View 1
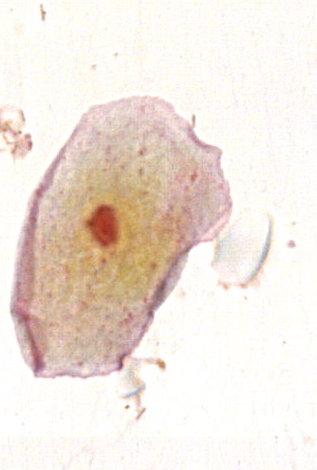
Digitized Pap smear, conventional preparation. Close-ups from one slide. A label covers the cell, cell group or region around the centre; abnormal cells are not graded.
Normal cells (NILM).
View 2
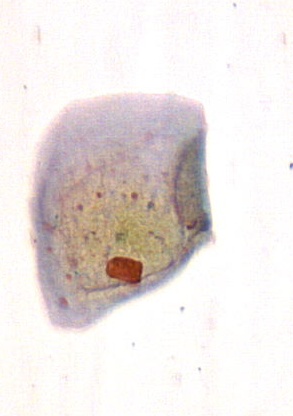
Normal cells (NILM).
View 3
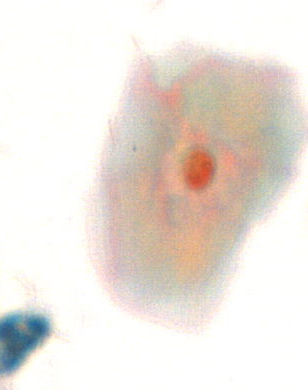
Read as normal cells (NILM).
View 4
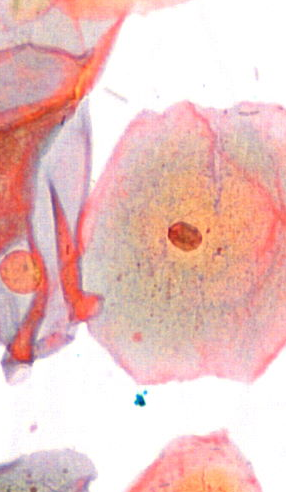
Classified as normal cells (NILM).
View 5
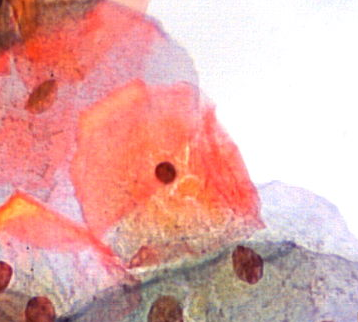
Classified as normal cells (NILM).